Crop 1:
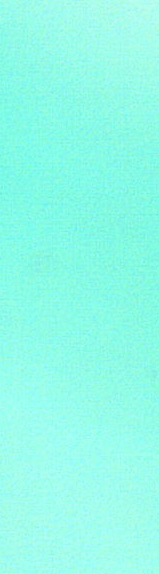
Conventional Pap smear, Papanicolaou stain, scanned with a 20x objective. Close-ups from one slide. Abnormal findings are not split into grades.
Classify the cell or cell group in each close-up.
Not interpretable.
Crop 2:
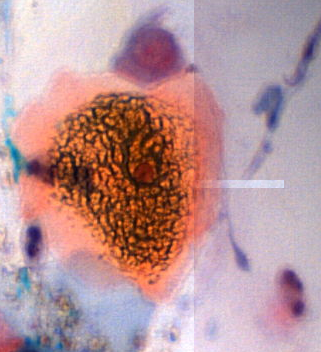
Read as not interpretable.
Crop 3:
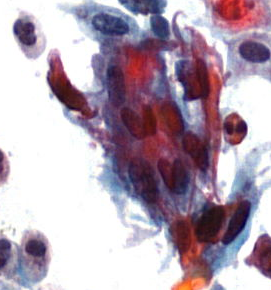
Interpretation: abnormal cells (epithelial cell abnormality).
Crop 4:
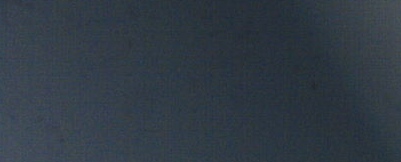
Seen here: not interpretable.